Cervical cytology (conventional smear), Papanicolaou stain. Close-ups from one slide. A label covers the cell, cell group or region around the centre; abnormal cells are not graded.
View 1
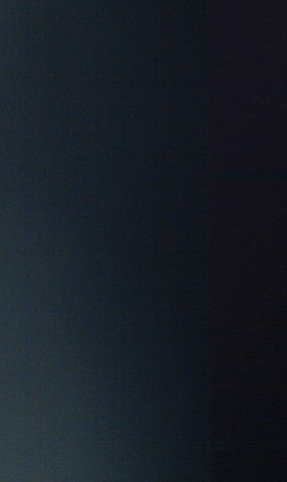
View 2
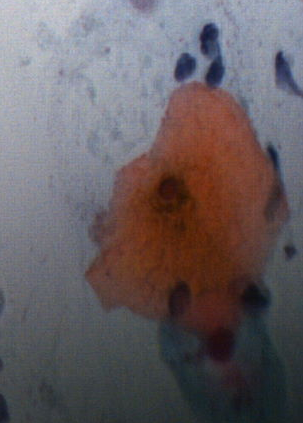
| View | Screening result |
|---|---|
| 1 | unsuitable for assessment |
| 2 | unsuitable for assessment |